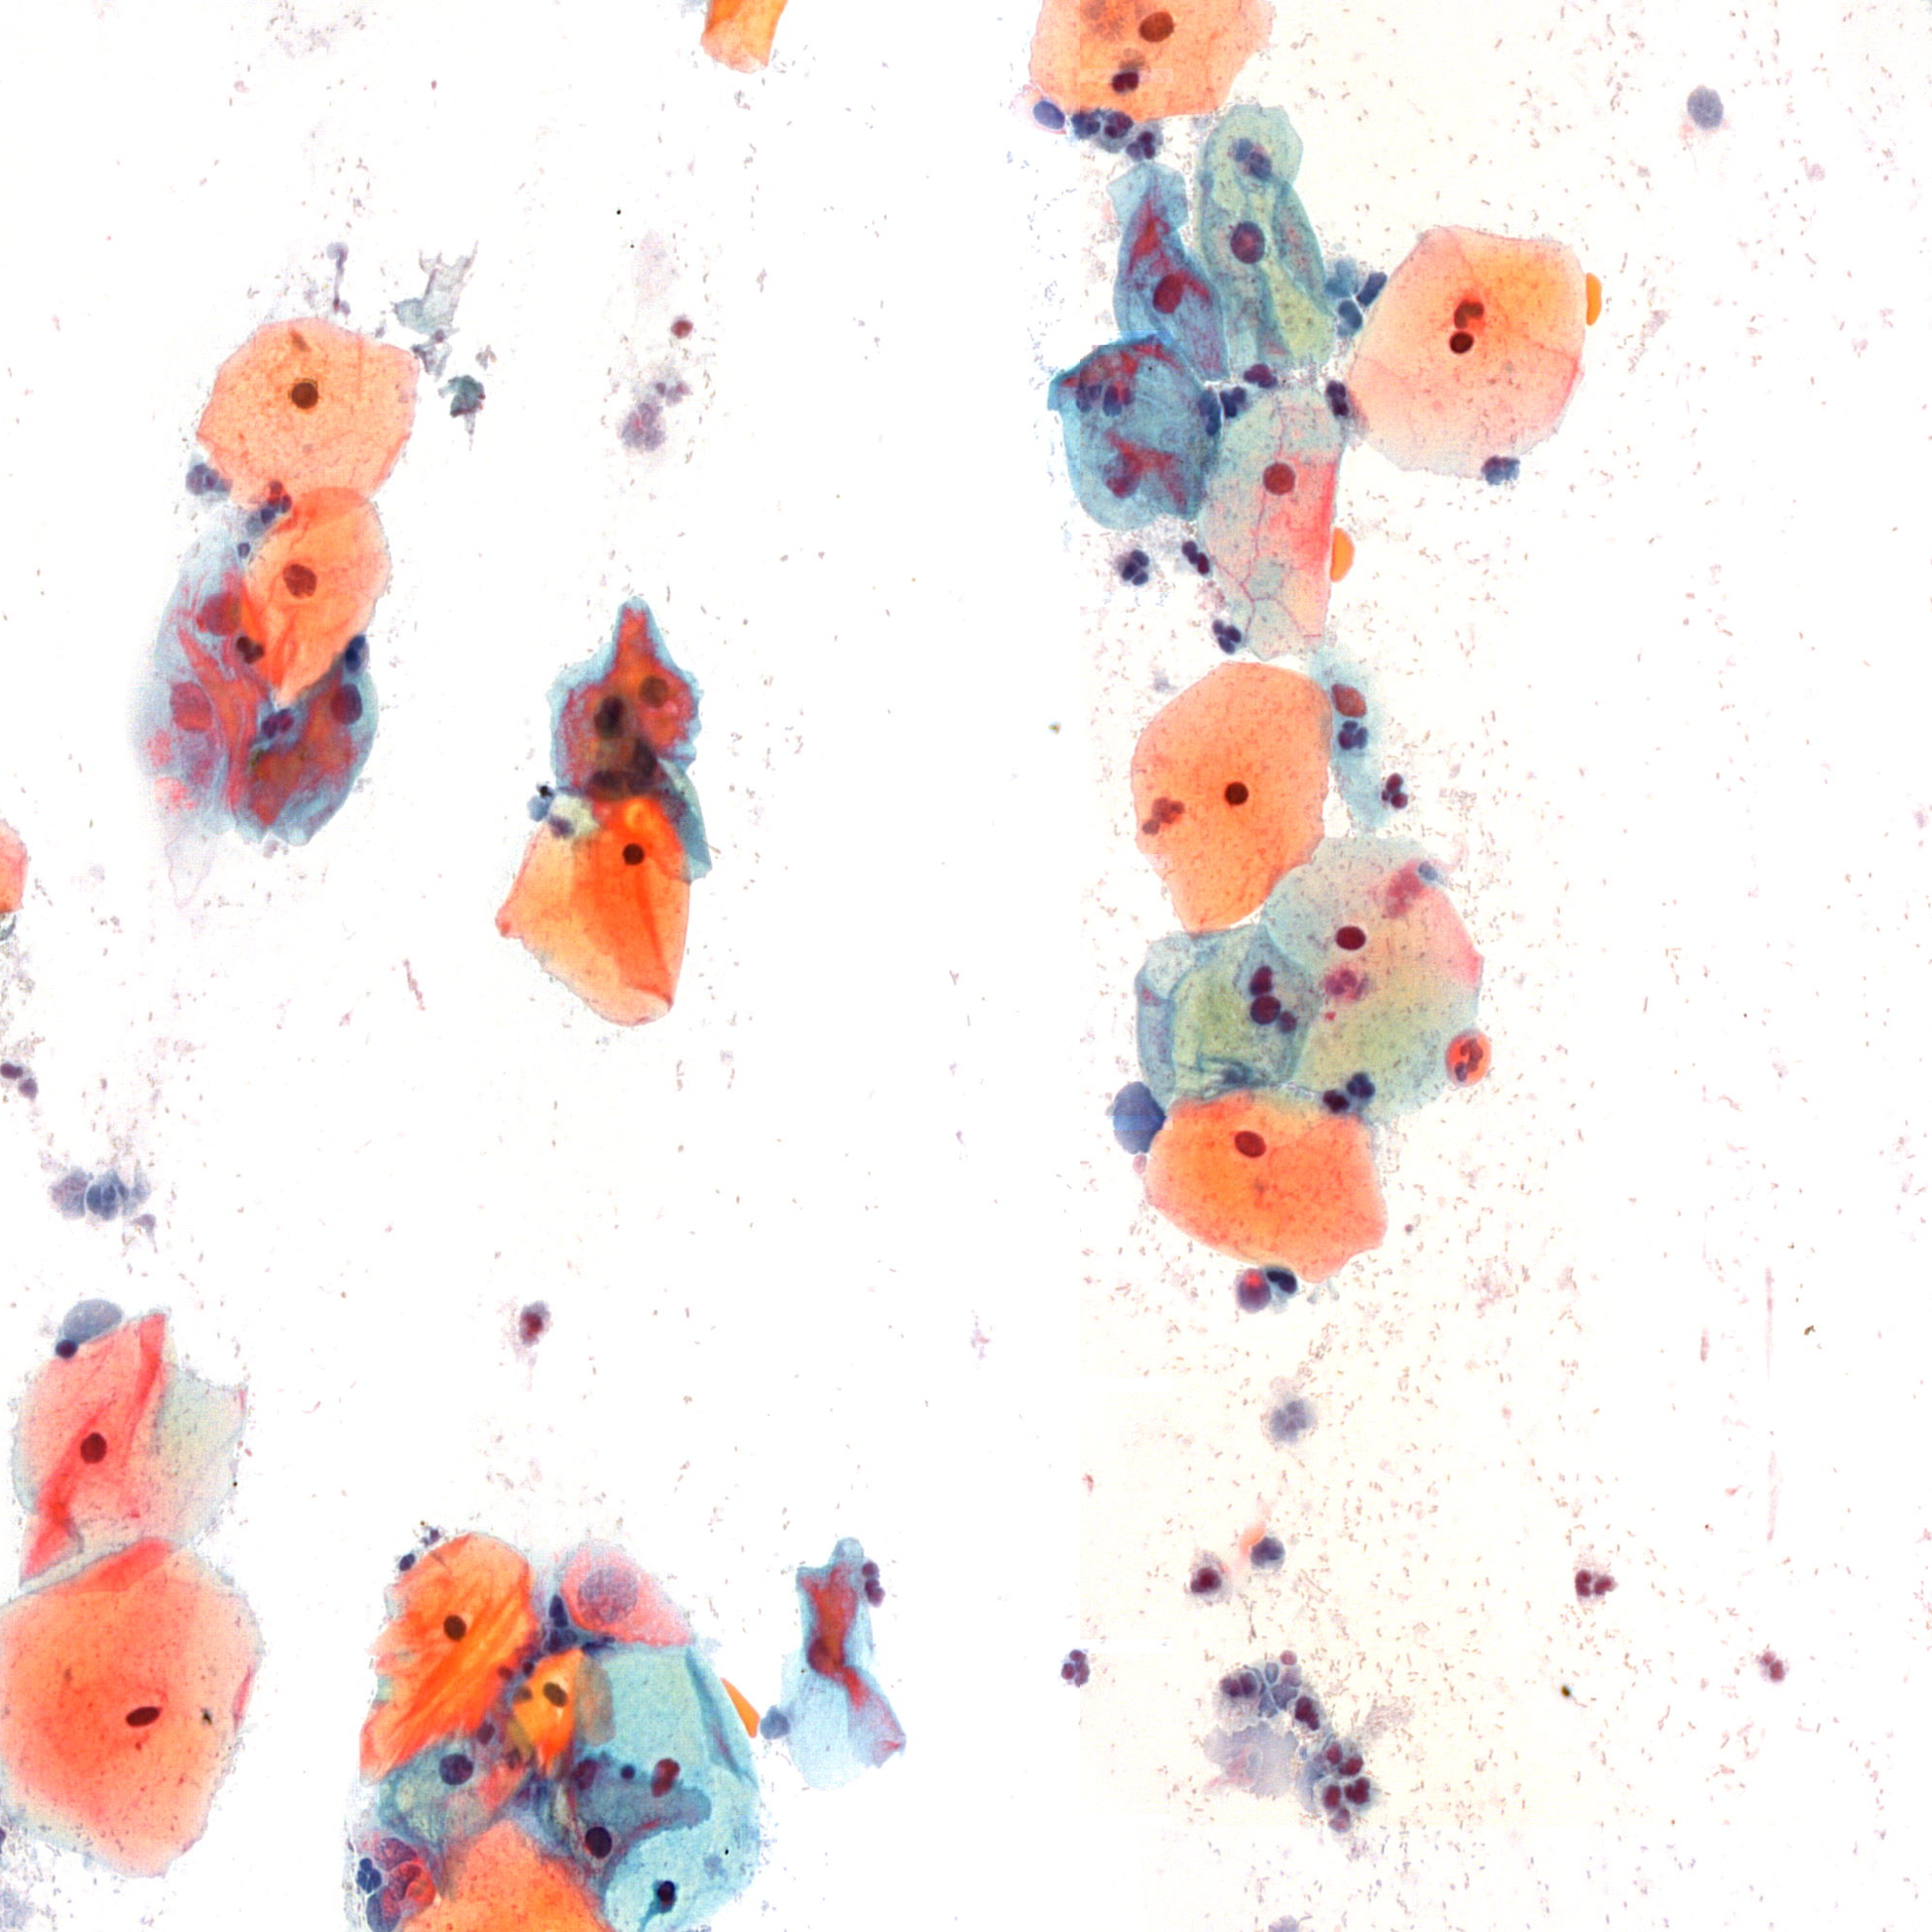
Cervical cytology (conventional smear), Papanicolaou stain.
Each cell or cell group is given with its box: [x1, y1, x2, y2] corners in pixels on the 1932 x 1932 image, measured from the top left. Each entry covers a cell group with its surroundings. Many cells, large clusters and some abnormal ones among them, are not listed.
1. Normal cells (NILM): [276, 1646, 624, 1932]